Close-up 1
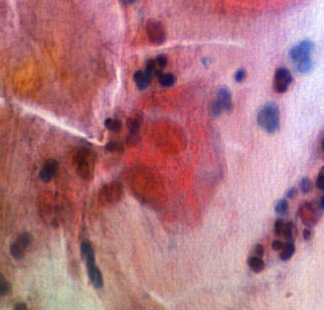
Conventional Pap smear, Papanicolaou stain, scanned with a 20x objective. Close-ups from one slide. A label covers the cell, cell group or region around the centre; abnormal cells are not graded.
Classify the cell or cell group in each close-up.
Classified as unsuitable for assessment.
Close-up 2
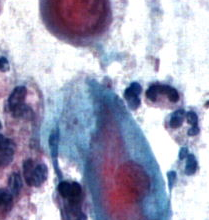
Classified as unsuitable for assessment.
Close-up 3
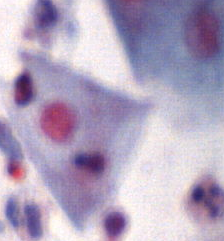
Read as unsuitable for assessment.
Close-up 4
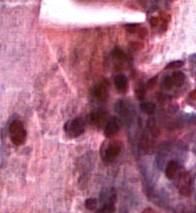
Interpretation: unsuitable for assessment.